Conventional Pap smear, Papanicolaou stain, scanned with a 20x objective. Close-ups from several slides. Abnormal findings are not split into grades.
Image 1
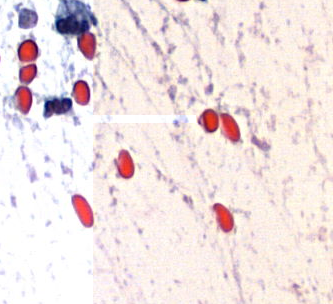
Screening result: not interpretable
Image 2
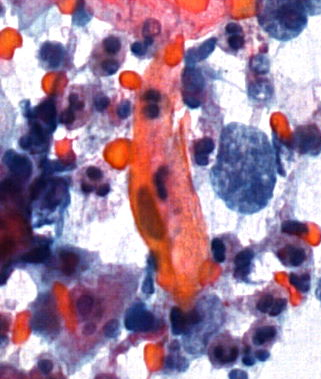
Screening result: epithelial cell abnormality
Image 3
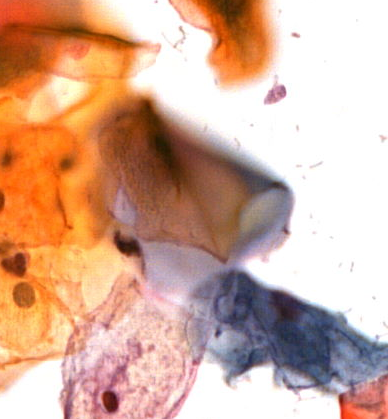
Screening result: no epithelial abnormality (NILM)